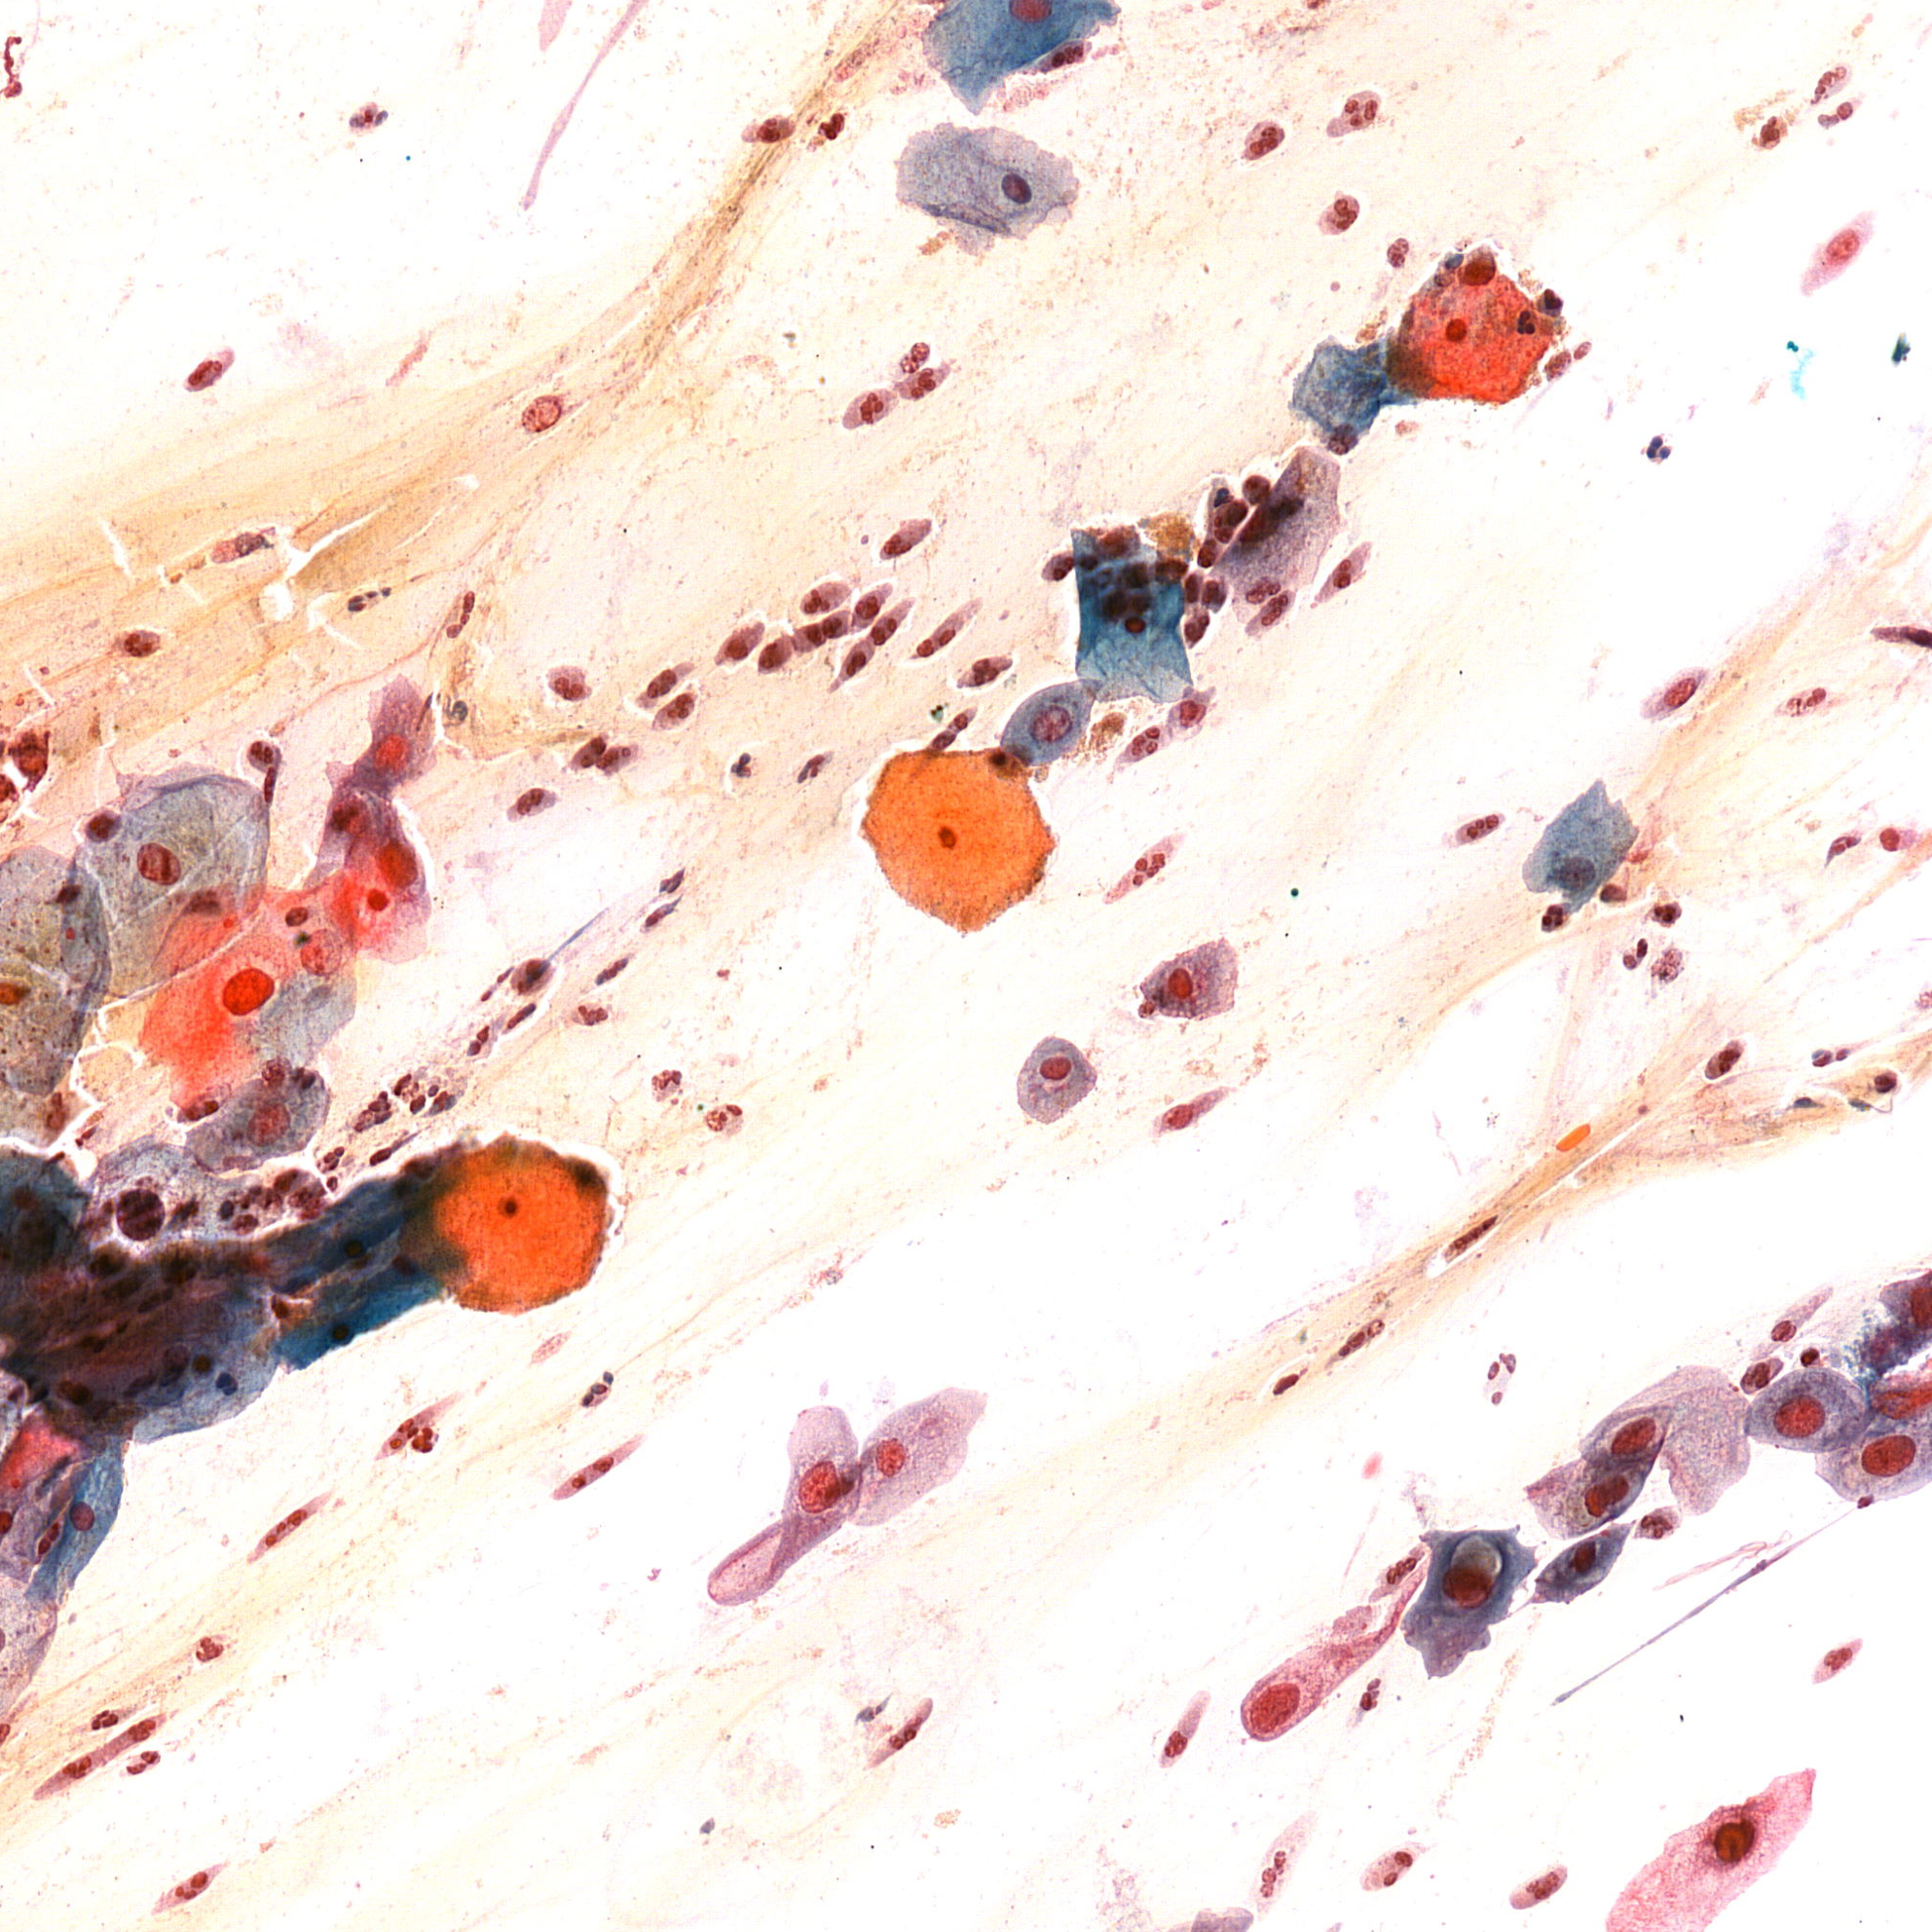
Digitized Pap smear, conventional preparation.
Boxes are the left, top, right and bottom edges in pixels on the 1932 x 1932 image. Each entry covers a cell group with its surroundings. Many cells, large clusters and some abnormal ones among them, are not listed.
Epithelial cell abnormality at left=241, top=702, right=520, bottom=1006
Epithelial cell abnormality at left=48, top=801, right=404, bottom=1227
Epithelial cell abnormality at left=0, top=908, right=190, bottom=1236
Epithelial cell abnormality at left=1743, top=1310, right=1932, bottom=1590
Epithelial cell abnormality at left=1322, top=1440, right=1608, bottom=1744